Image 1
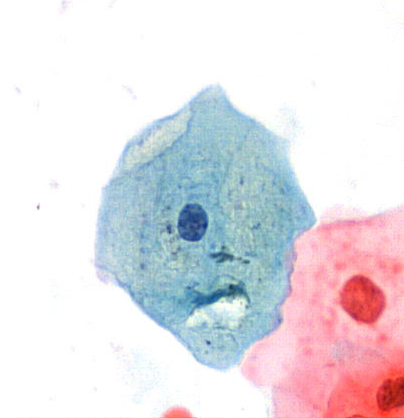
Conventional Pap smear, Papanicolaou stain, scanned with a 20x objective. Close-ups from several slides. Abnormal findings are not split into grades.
Read as no epithelial abnormality (NILM).
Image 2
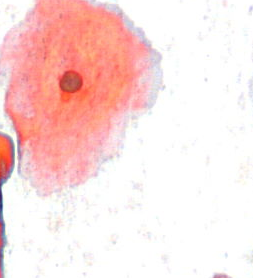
Seen here: no epithelial abnormality (NILM).
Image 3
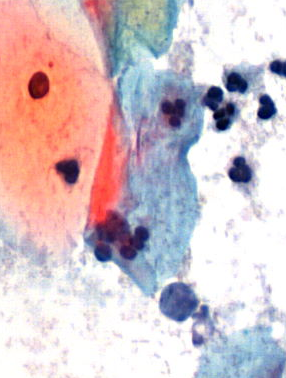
Classified as no epithelial abnormality (NILM).
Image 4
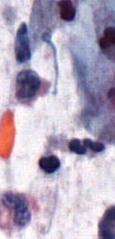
Read as not suitable for evaluation.